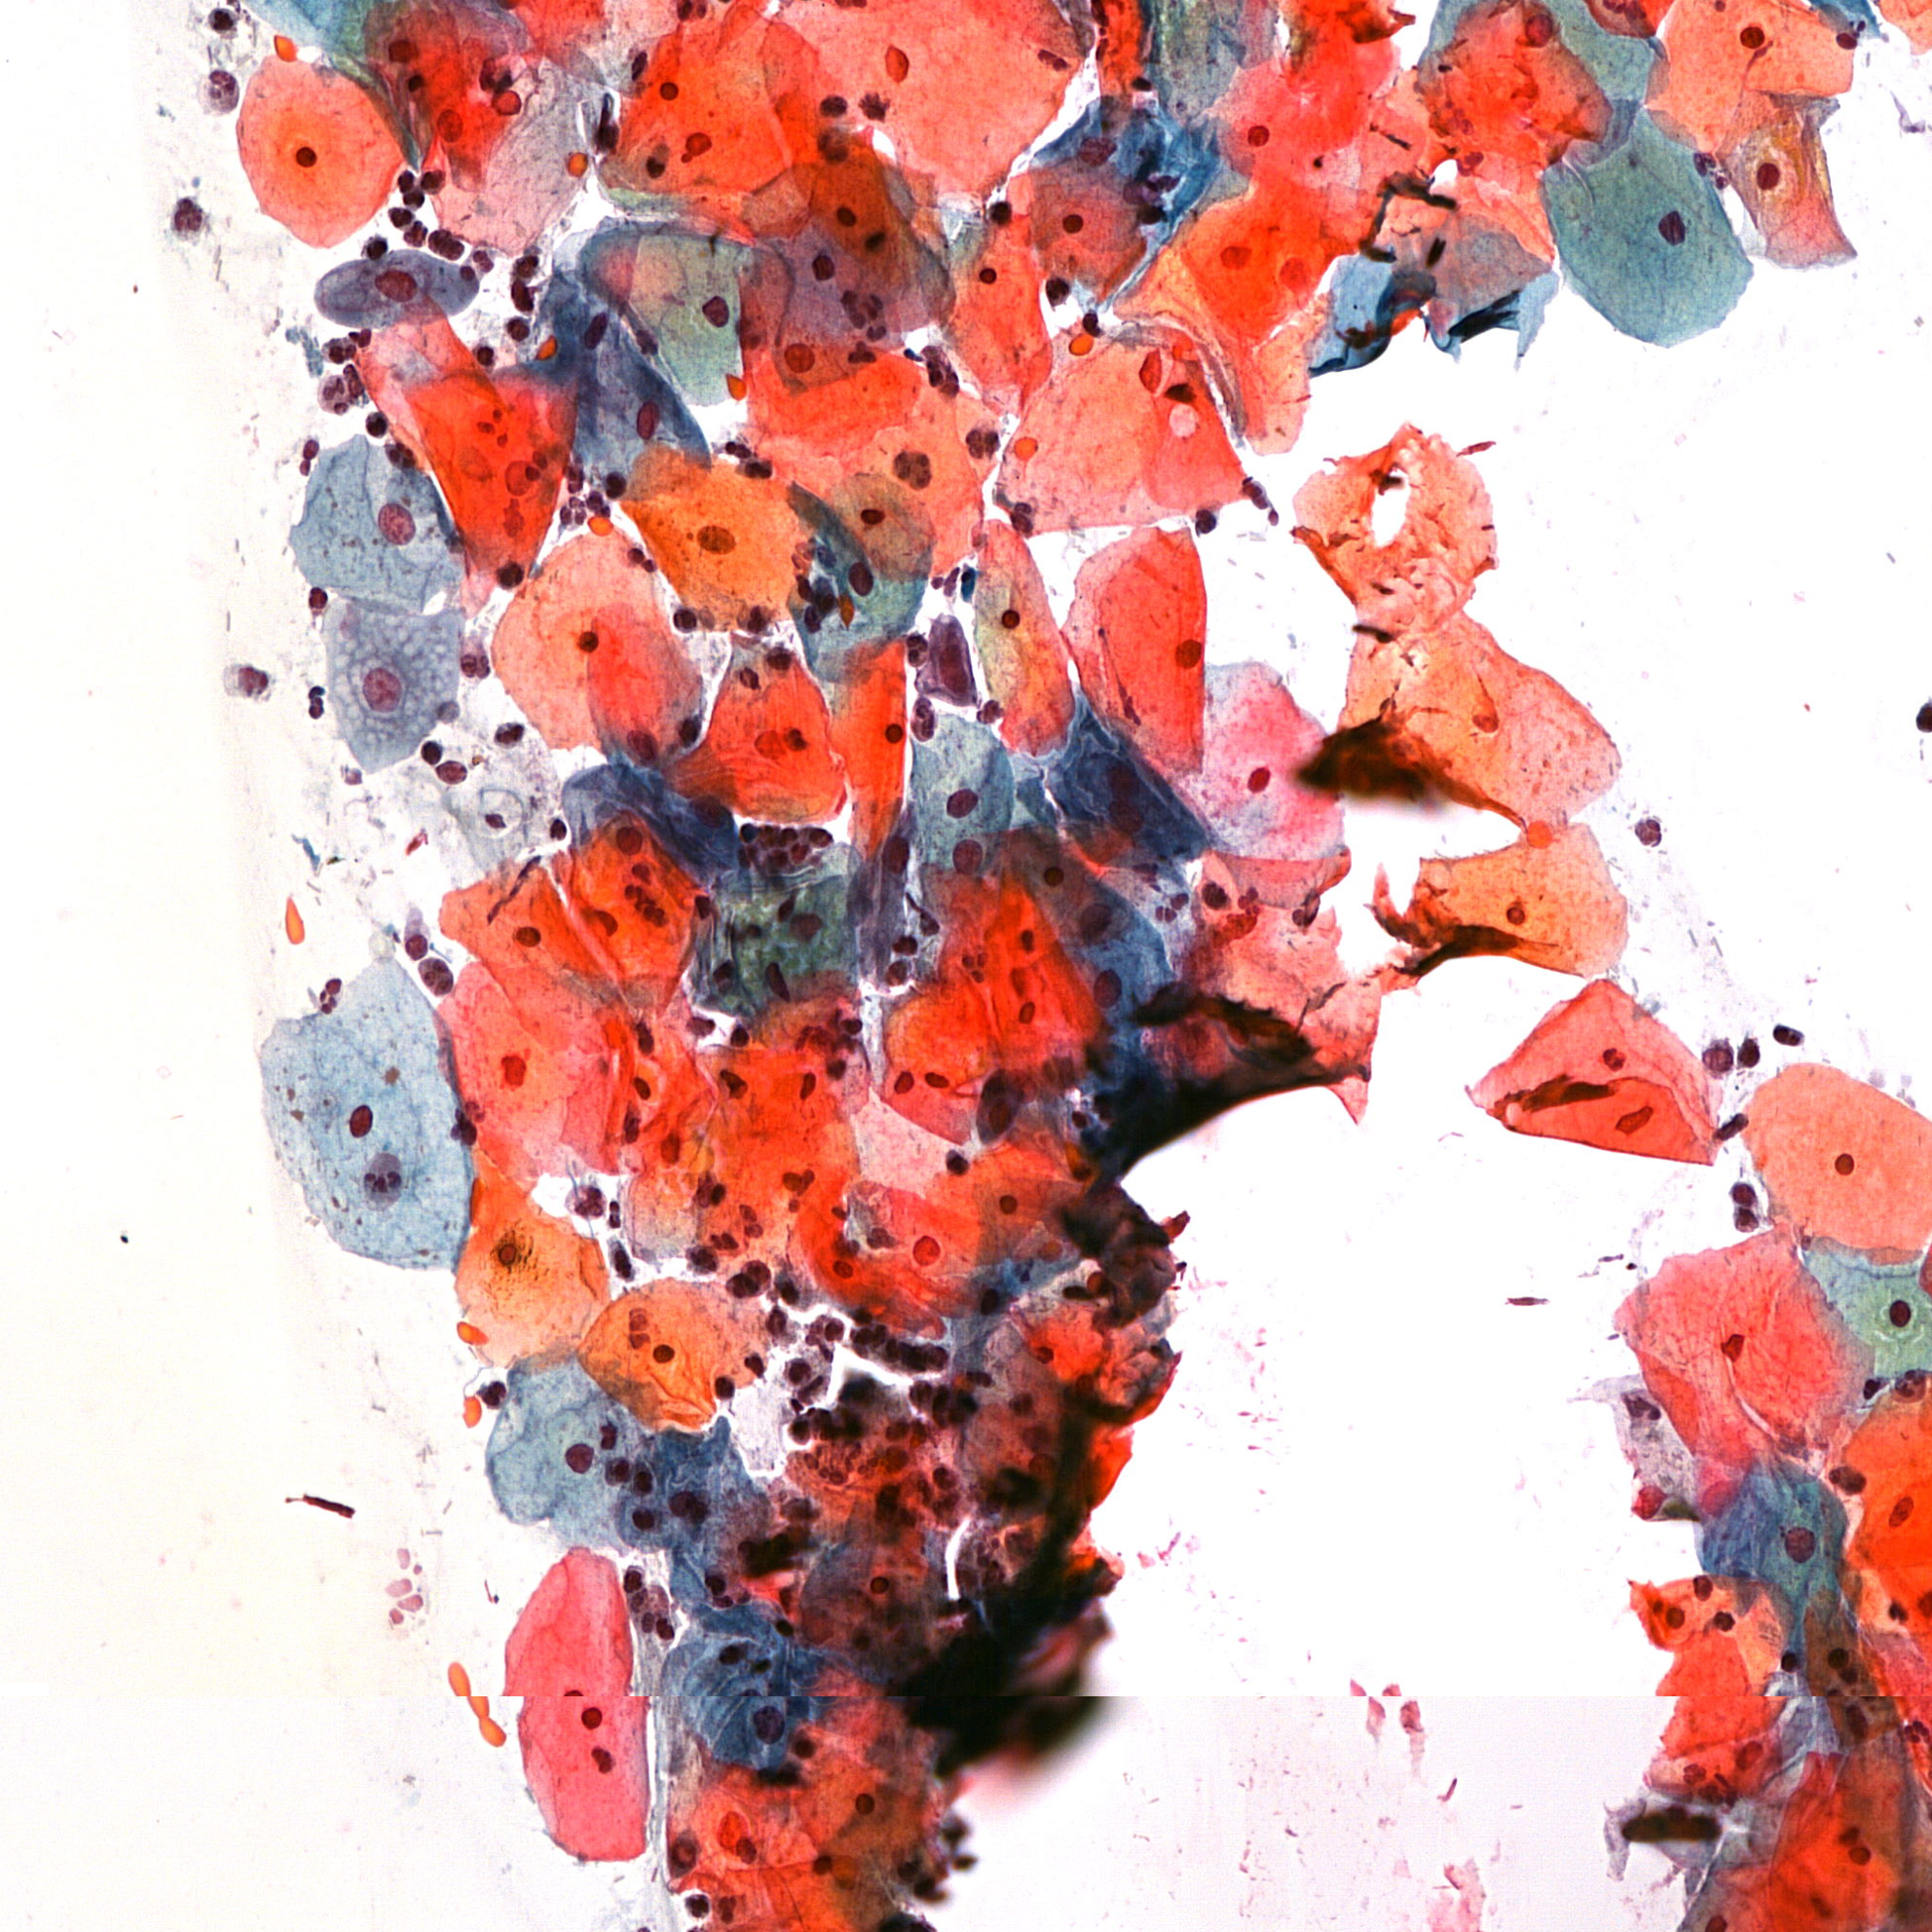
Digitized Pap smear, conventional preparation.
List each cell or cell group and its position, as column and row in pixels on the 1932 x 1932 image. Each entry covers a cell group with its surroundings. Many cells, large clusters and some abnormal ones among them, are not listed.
Negative for intraepithelial lesion or malignancy (NILM): column 1010, row 822; column 771, row 939; column 369, row 1121; column 611, row 1449; column 1766, row 1555